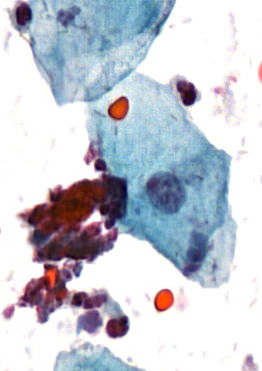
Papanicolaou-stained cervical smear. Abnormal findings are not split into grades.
Classified as epithelial cell abnormality.